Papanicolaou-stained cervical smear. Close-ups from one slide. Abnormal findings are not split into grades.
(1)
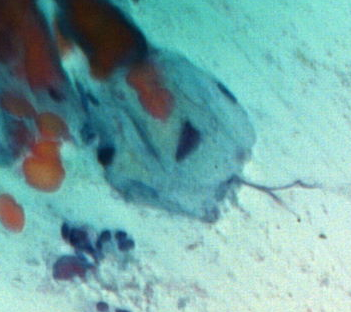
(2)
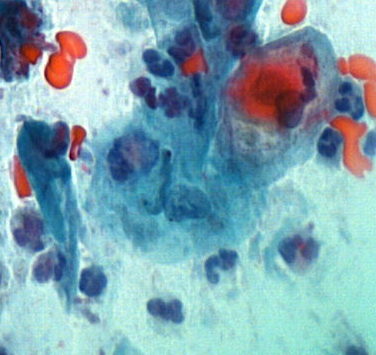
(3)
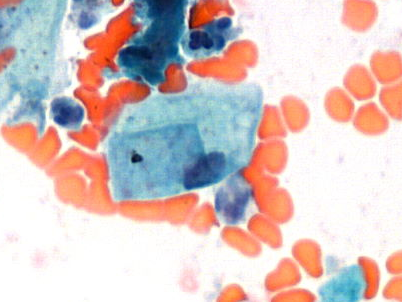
Image 1: no epithelial abnormality (NILM)
Image 2: abnormal cells (epithelial cell abnormality)
Image 3: abnormal cells (epithelial cell abnormality)